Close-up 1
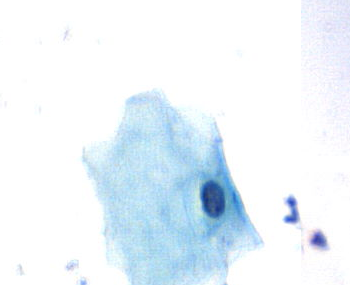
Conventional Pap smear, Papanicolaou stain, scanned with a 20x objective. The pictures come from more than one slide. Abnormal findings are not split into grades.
Seen here: normal cells (NILM).
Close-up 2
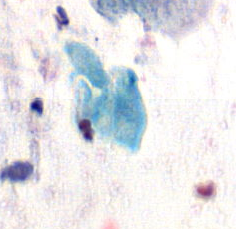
Classified as not suitable for evaluation.
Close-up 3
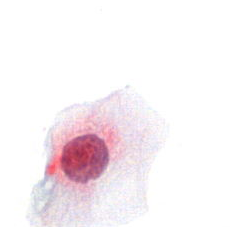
Classified as abnormal epithelial cells.
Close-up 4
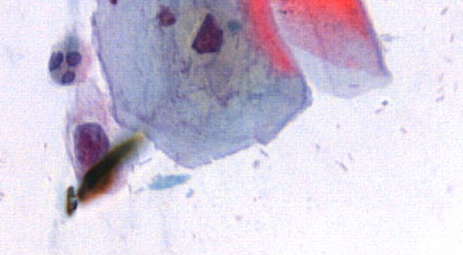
Classified as normal cells (NILM).
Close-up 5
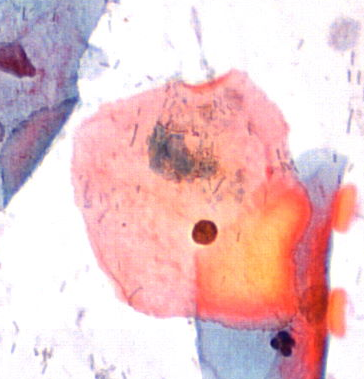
Normal cells (NILM).